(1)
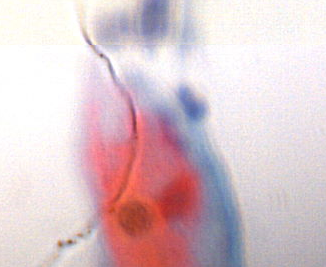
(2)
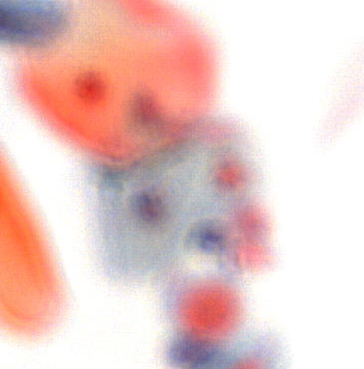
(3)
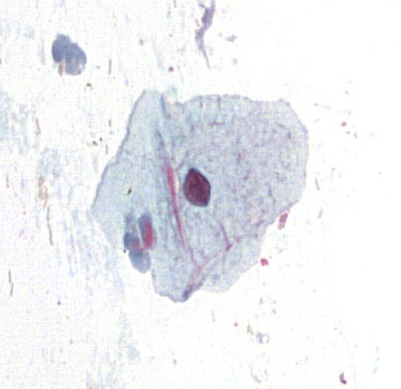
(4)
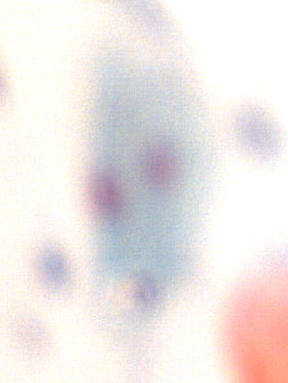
Papanicolaou-stained cervical smear.
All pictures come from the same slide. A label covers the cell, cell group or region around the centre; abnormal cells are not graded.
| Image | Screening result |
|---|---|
| 1 | not suitable for evaluation |
| 2 | not suitable for evaluation |
| 3 | negative for intraepithelial lesion or malignancy (NILM) |
| 4 | not suitable for evaluation |